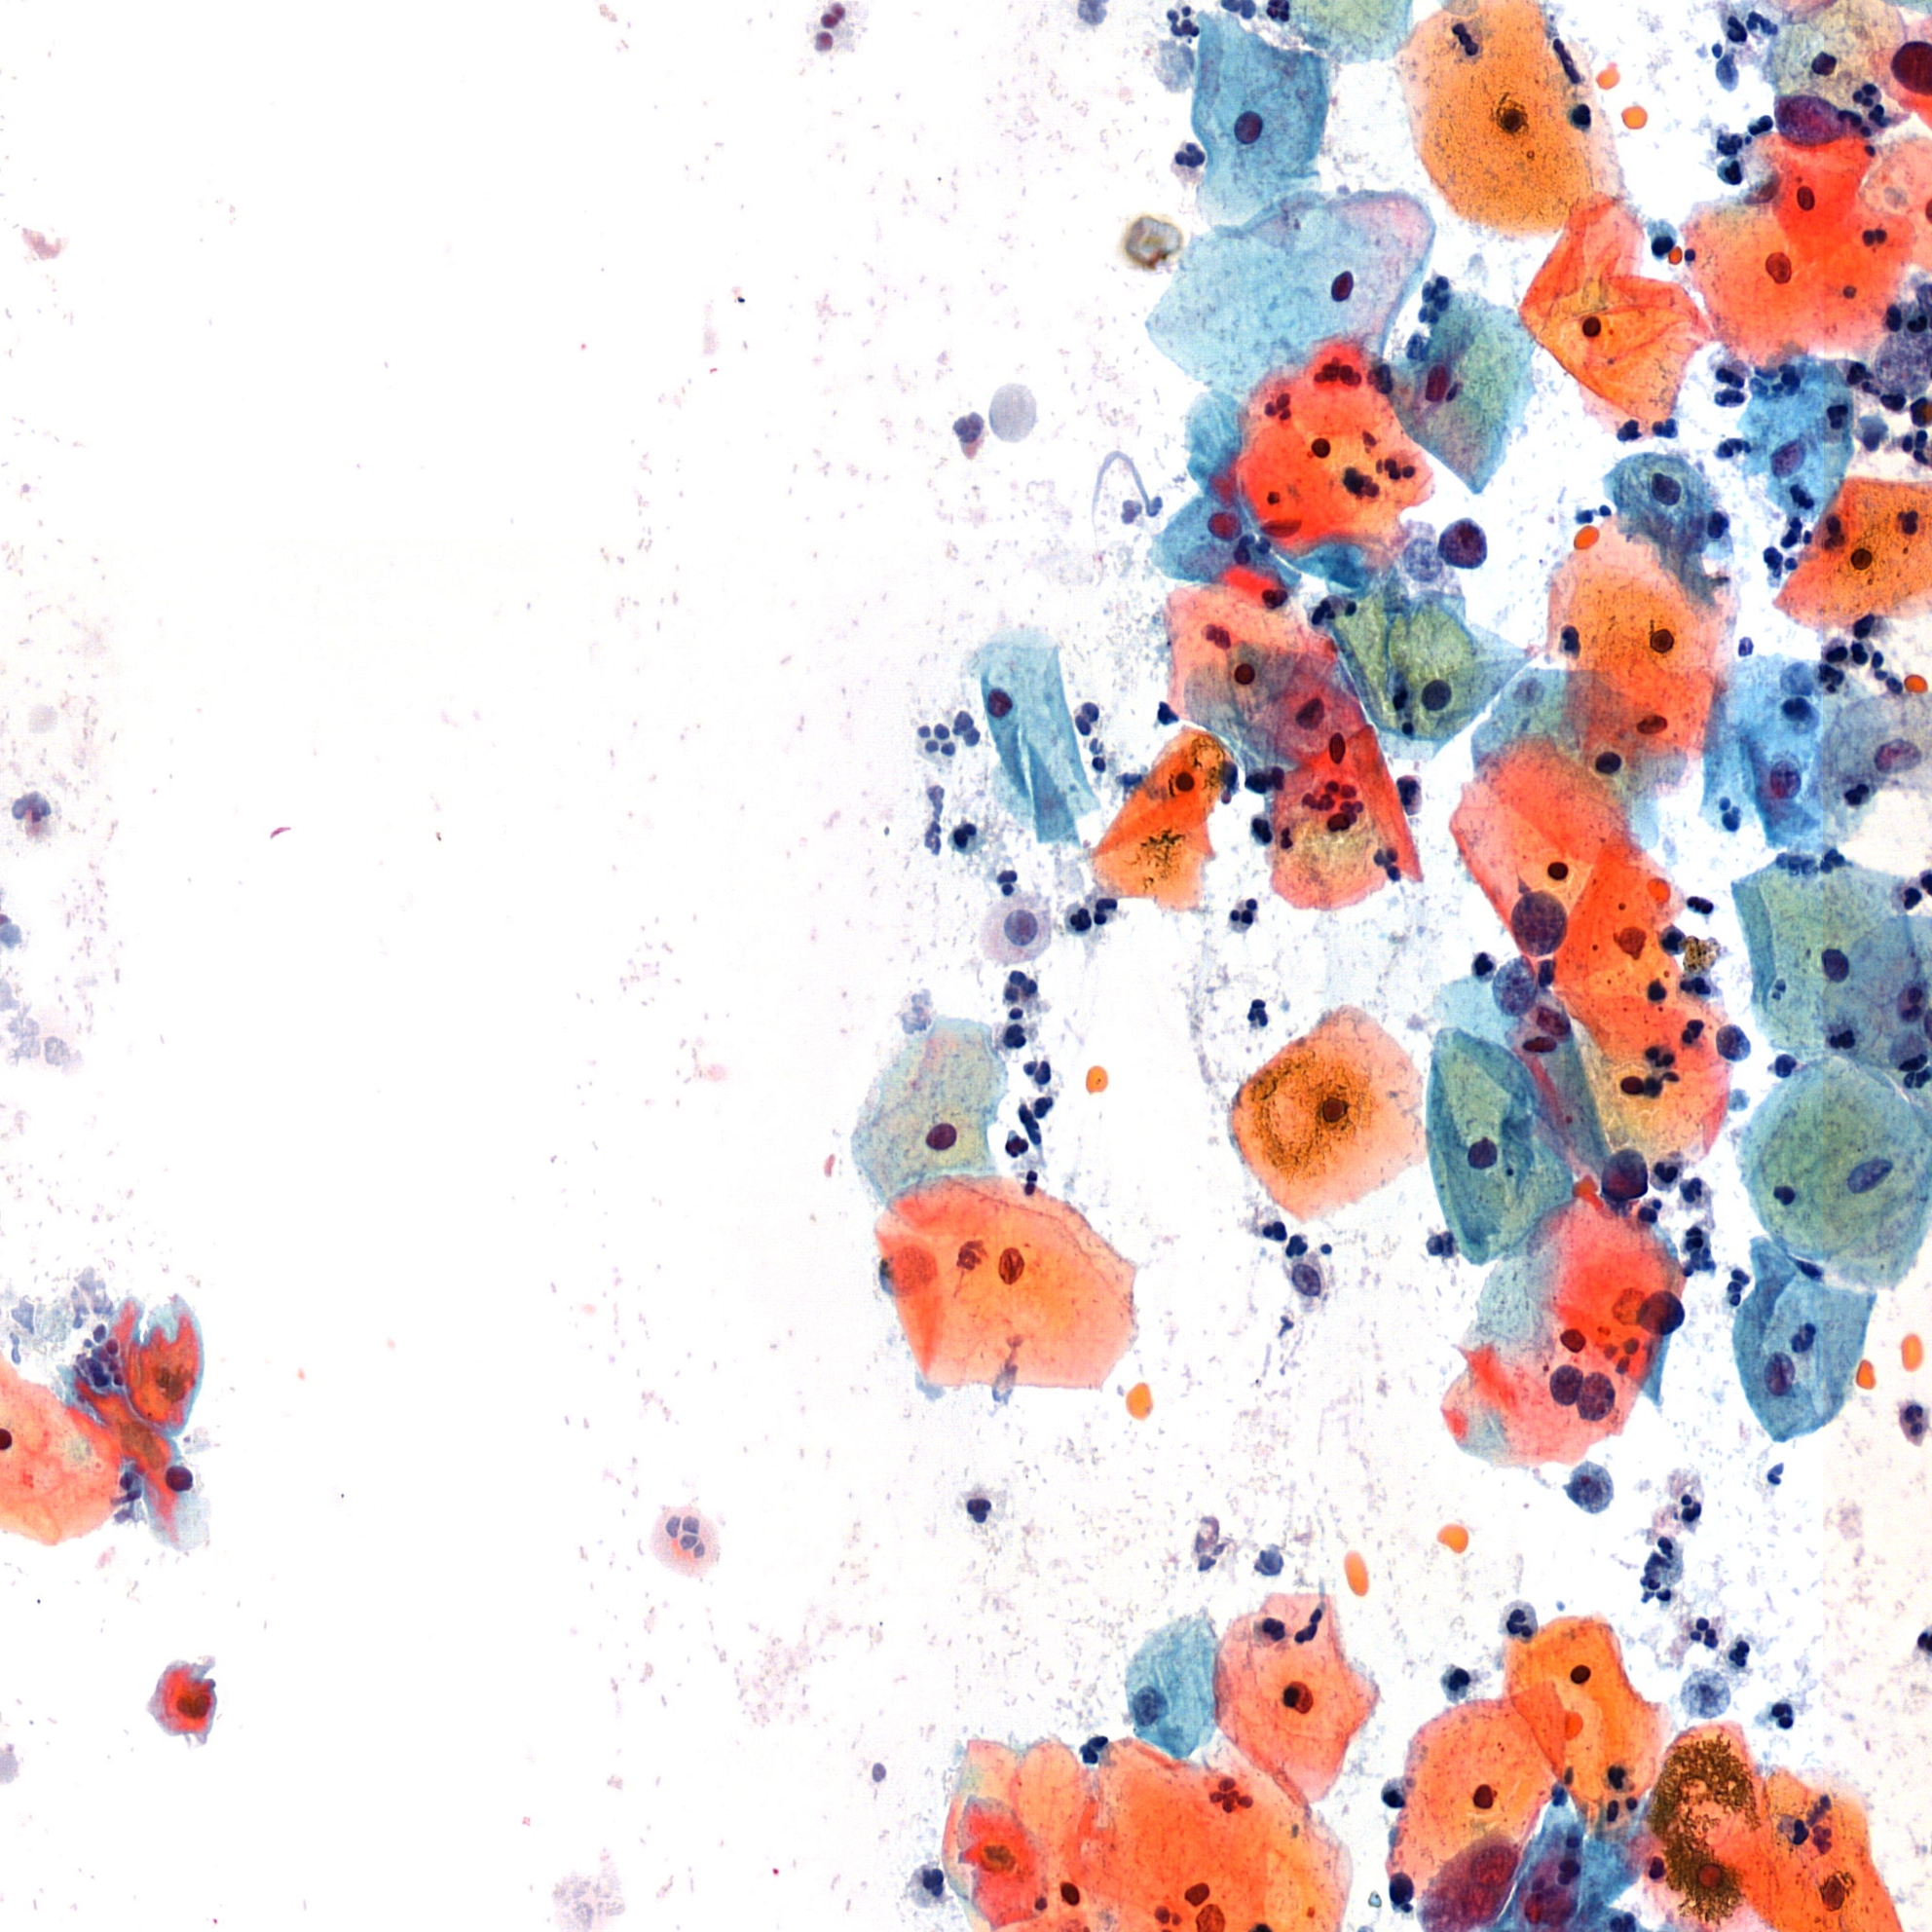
Conventional Pap smear, Papanicolaou stain, scanned with a 20x objective.
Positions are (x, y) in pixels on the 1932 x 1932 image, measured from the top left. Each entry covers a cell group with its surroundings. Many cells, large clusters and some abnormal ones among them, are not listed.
- (1370, 20): not interpretable
- (1272, 696): normal cells (NILM)
- (1032, 731): normal cells (NILM)
- (931, 1109): normal cells (NILM)
- (1187, 1689): normal cells (NILM)